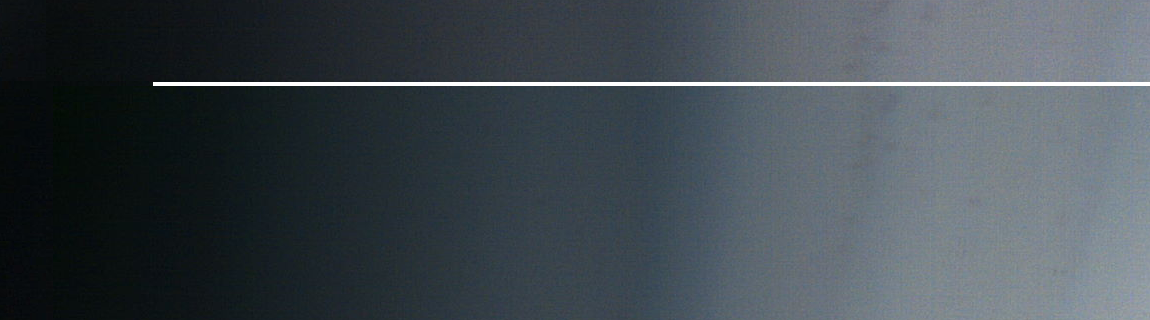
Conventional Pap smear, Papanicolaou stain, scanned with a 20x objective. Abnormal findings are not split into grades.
Not suitable for evaluation.